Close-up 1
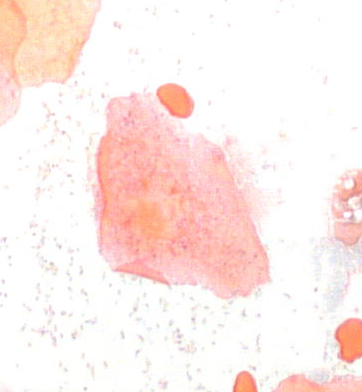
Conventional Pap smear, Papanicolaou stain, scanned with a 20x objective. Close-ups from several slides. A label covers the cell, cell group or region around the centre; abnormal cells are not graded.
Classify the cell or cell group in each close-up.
Interpretation: not interpretable.
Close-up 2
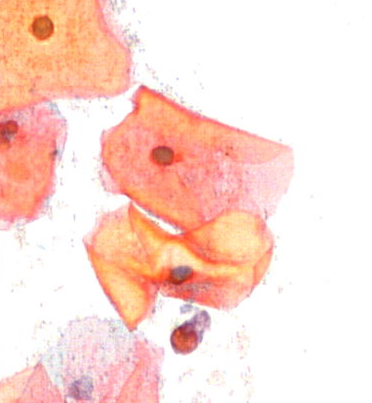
No epithelial abnormality (NILM).
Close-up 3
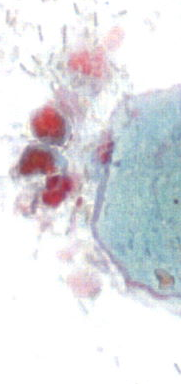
Seen here: no epithelial abnormality (NILM).
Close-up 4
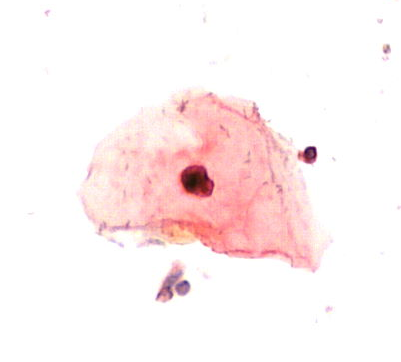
No epithelial abnormality (NILM).
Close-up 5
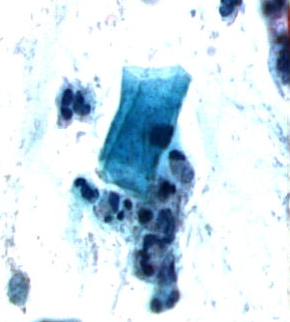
Read as no epithelial abnormality (NILM).